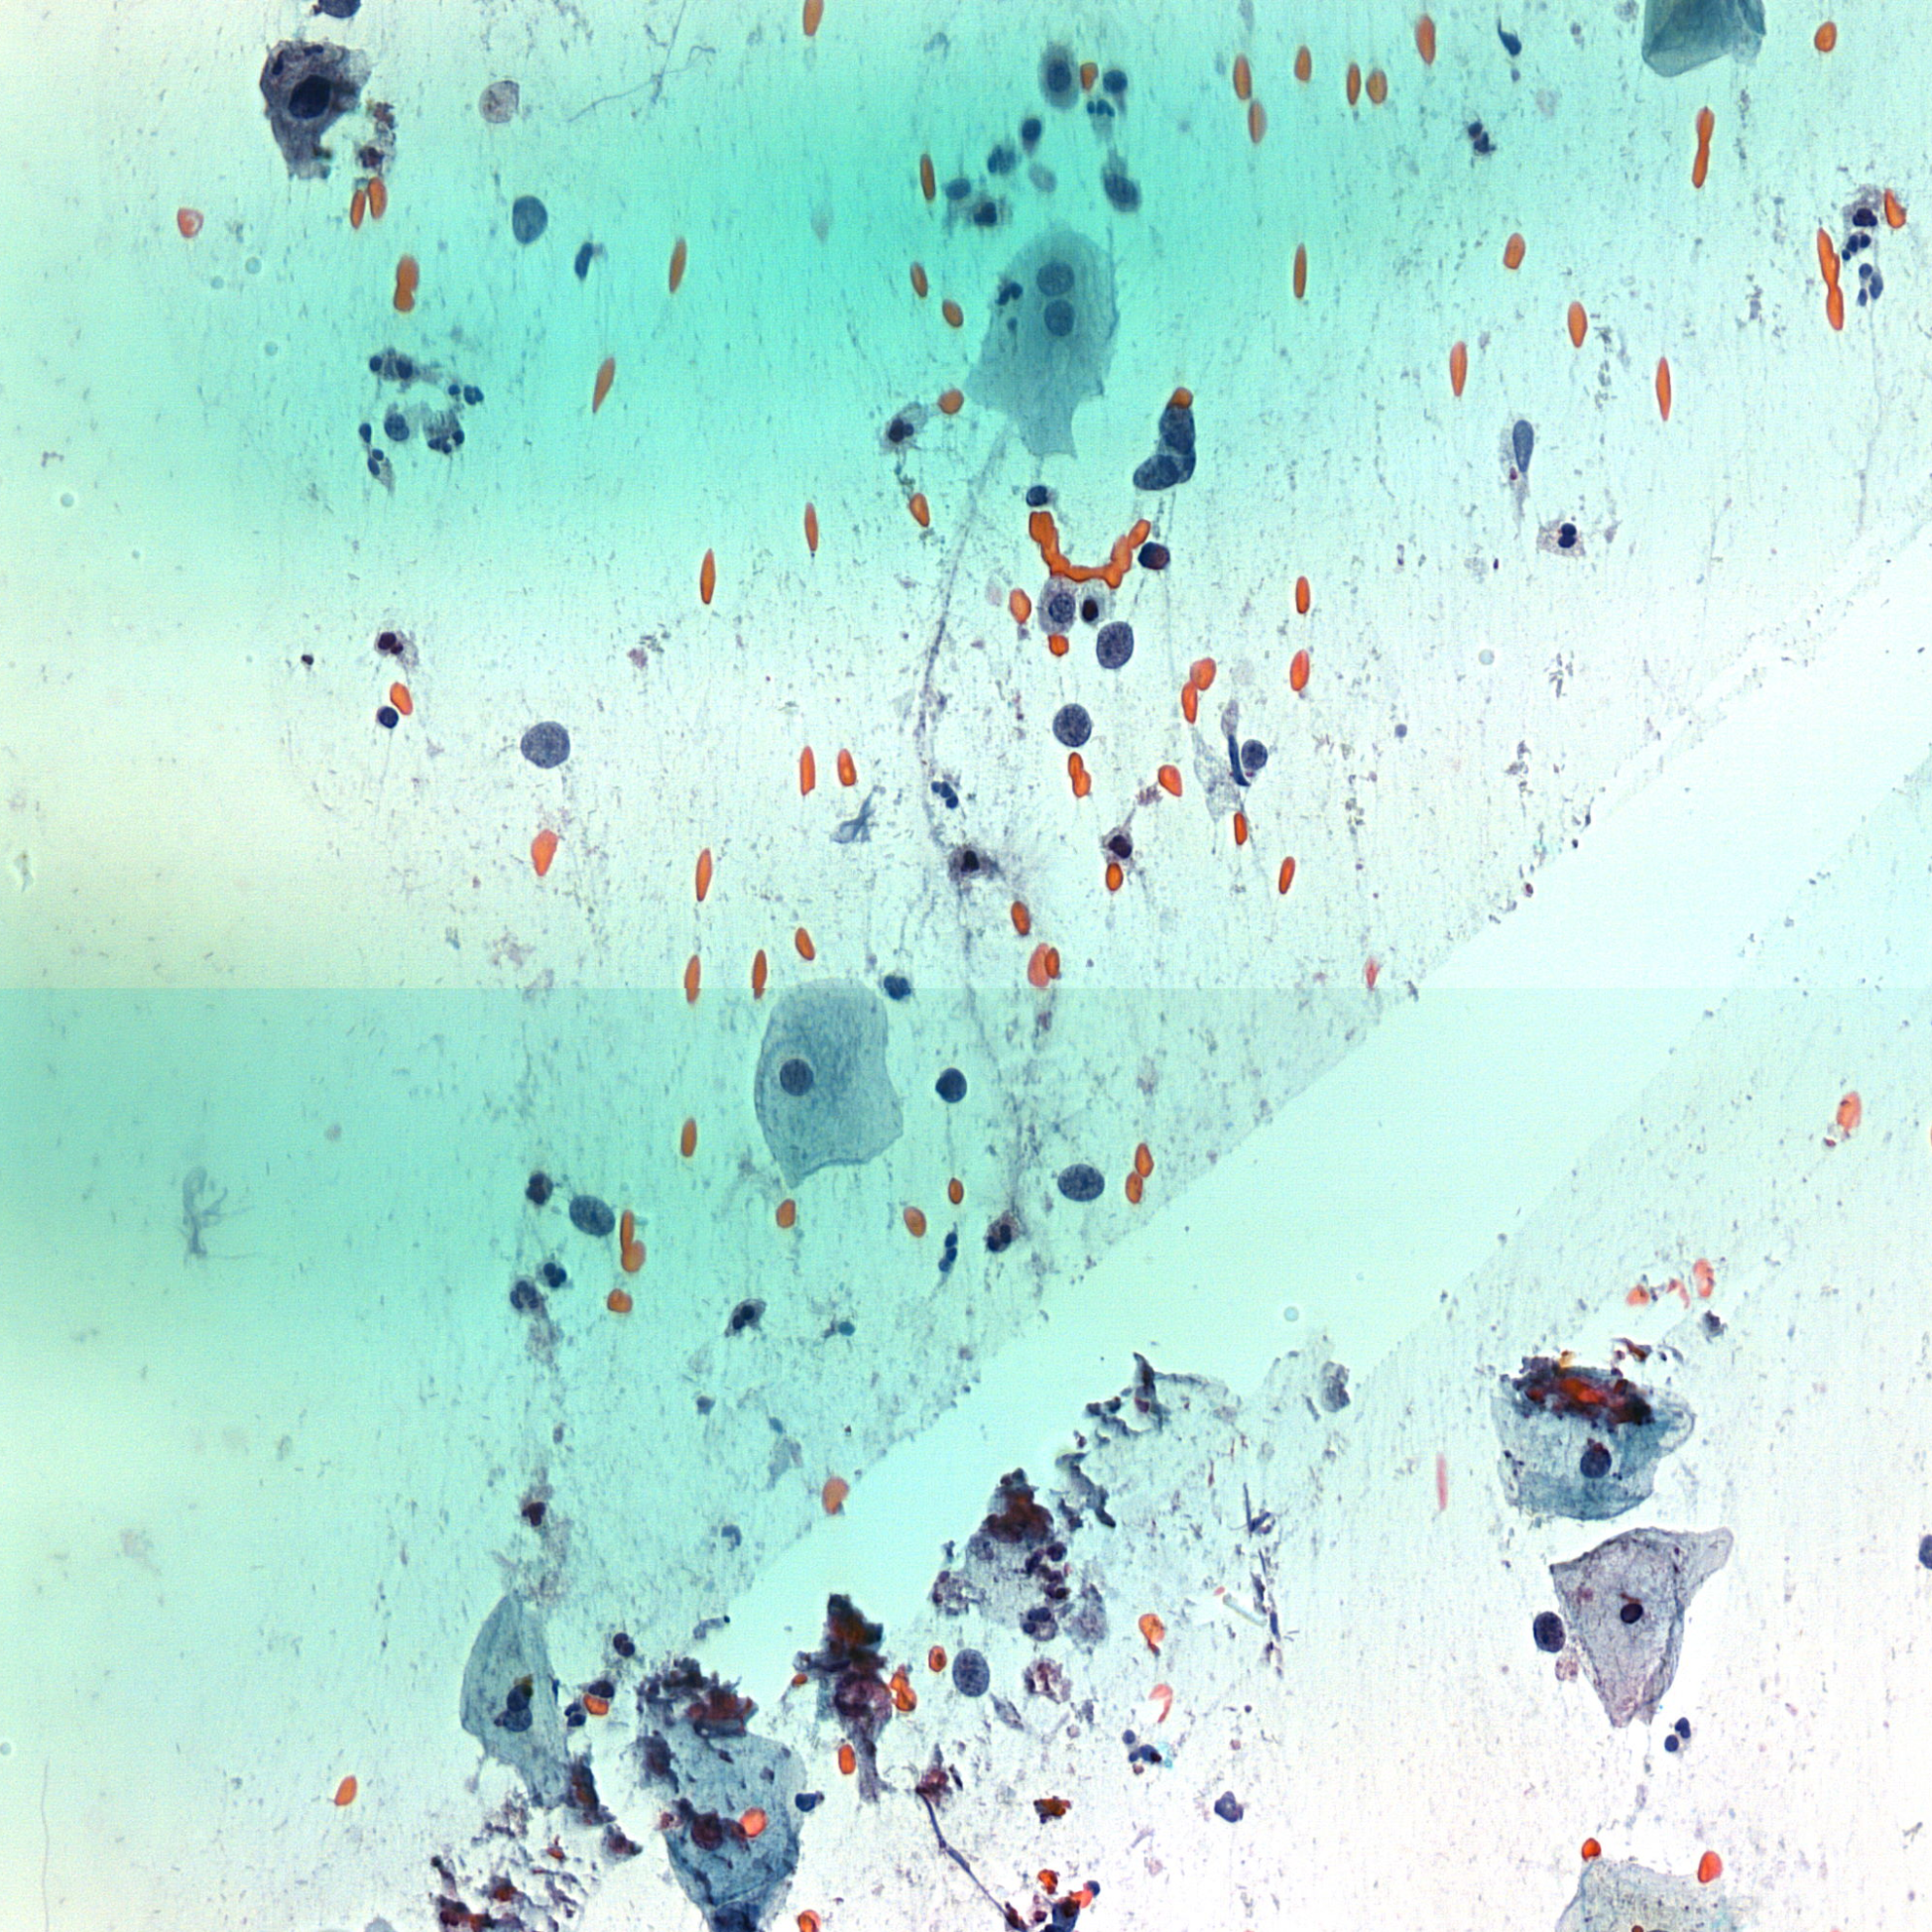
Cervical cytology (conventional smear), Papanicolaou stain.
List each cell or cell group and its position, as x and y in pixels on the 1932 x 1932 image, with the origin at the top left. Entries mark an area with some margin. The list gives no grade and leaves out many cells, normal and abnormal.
Abnormal epithelial cells: x=310, y=62; x=515, y=1682
Normal, NILM: x=986, y=539; x=802, y=1073; x=1655, y=1591